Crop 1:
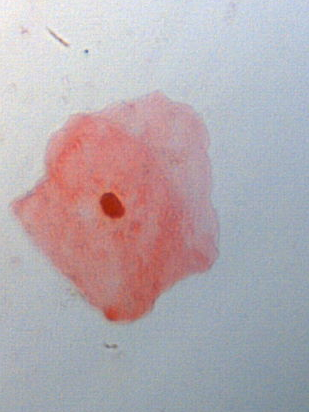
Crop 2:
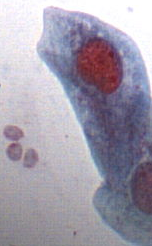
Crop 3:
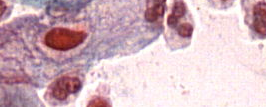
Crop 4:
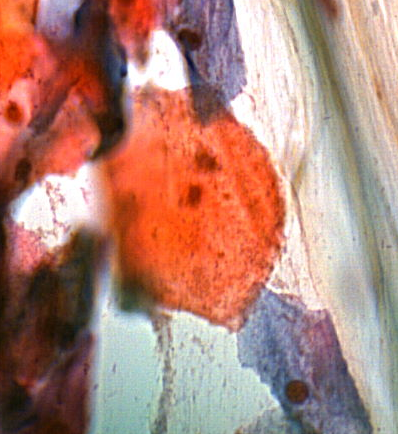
Digitized Pap smear, conventional preparation.
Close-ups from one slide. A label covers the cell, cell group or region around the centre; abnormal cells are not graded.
Crop 1: negative for intraepithelial lesion or malignancy (NILM)
Crop 2: epithelial cell abnormality
Crop 3: epithelial cell abnormality
Crop 4: negative for intraepithelial lesion or malignancy (NILM)